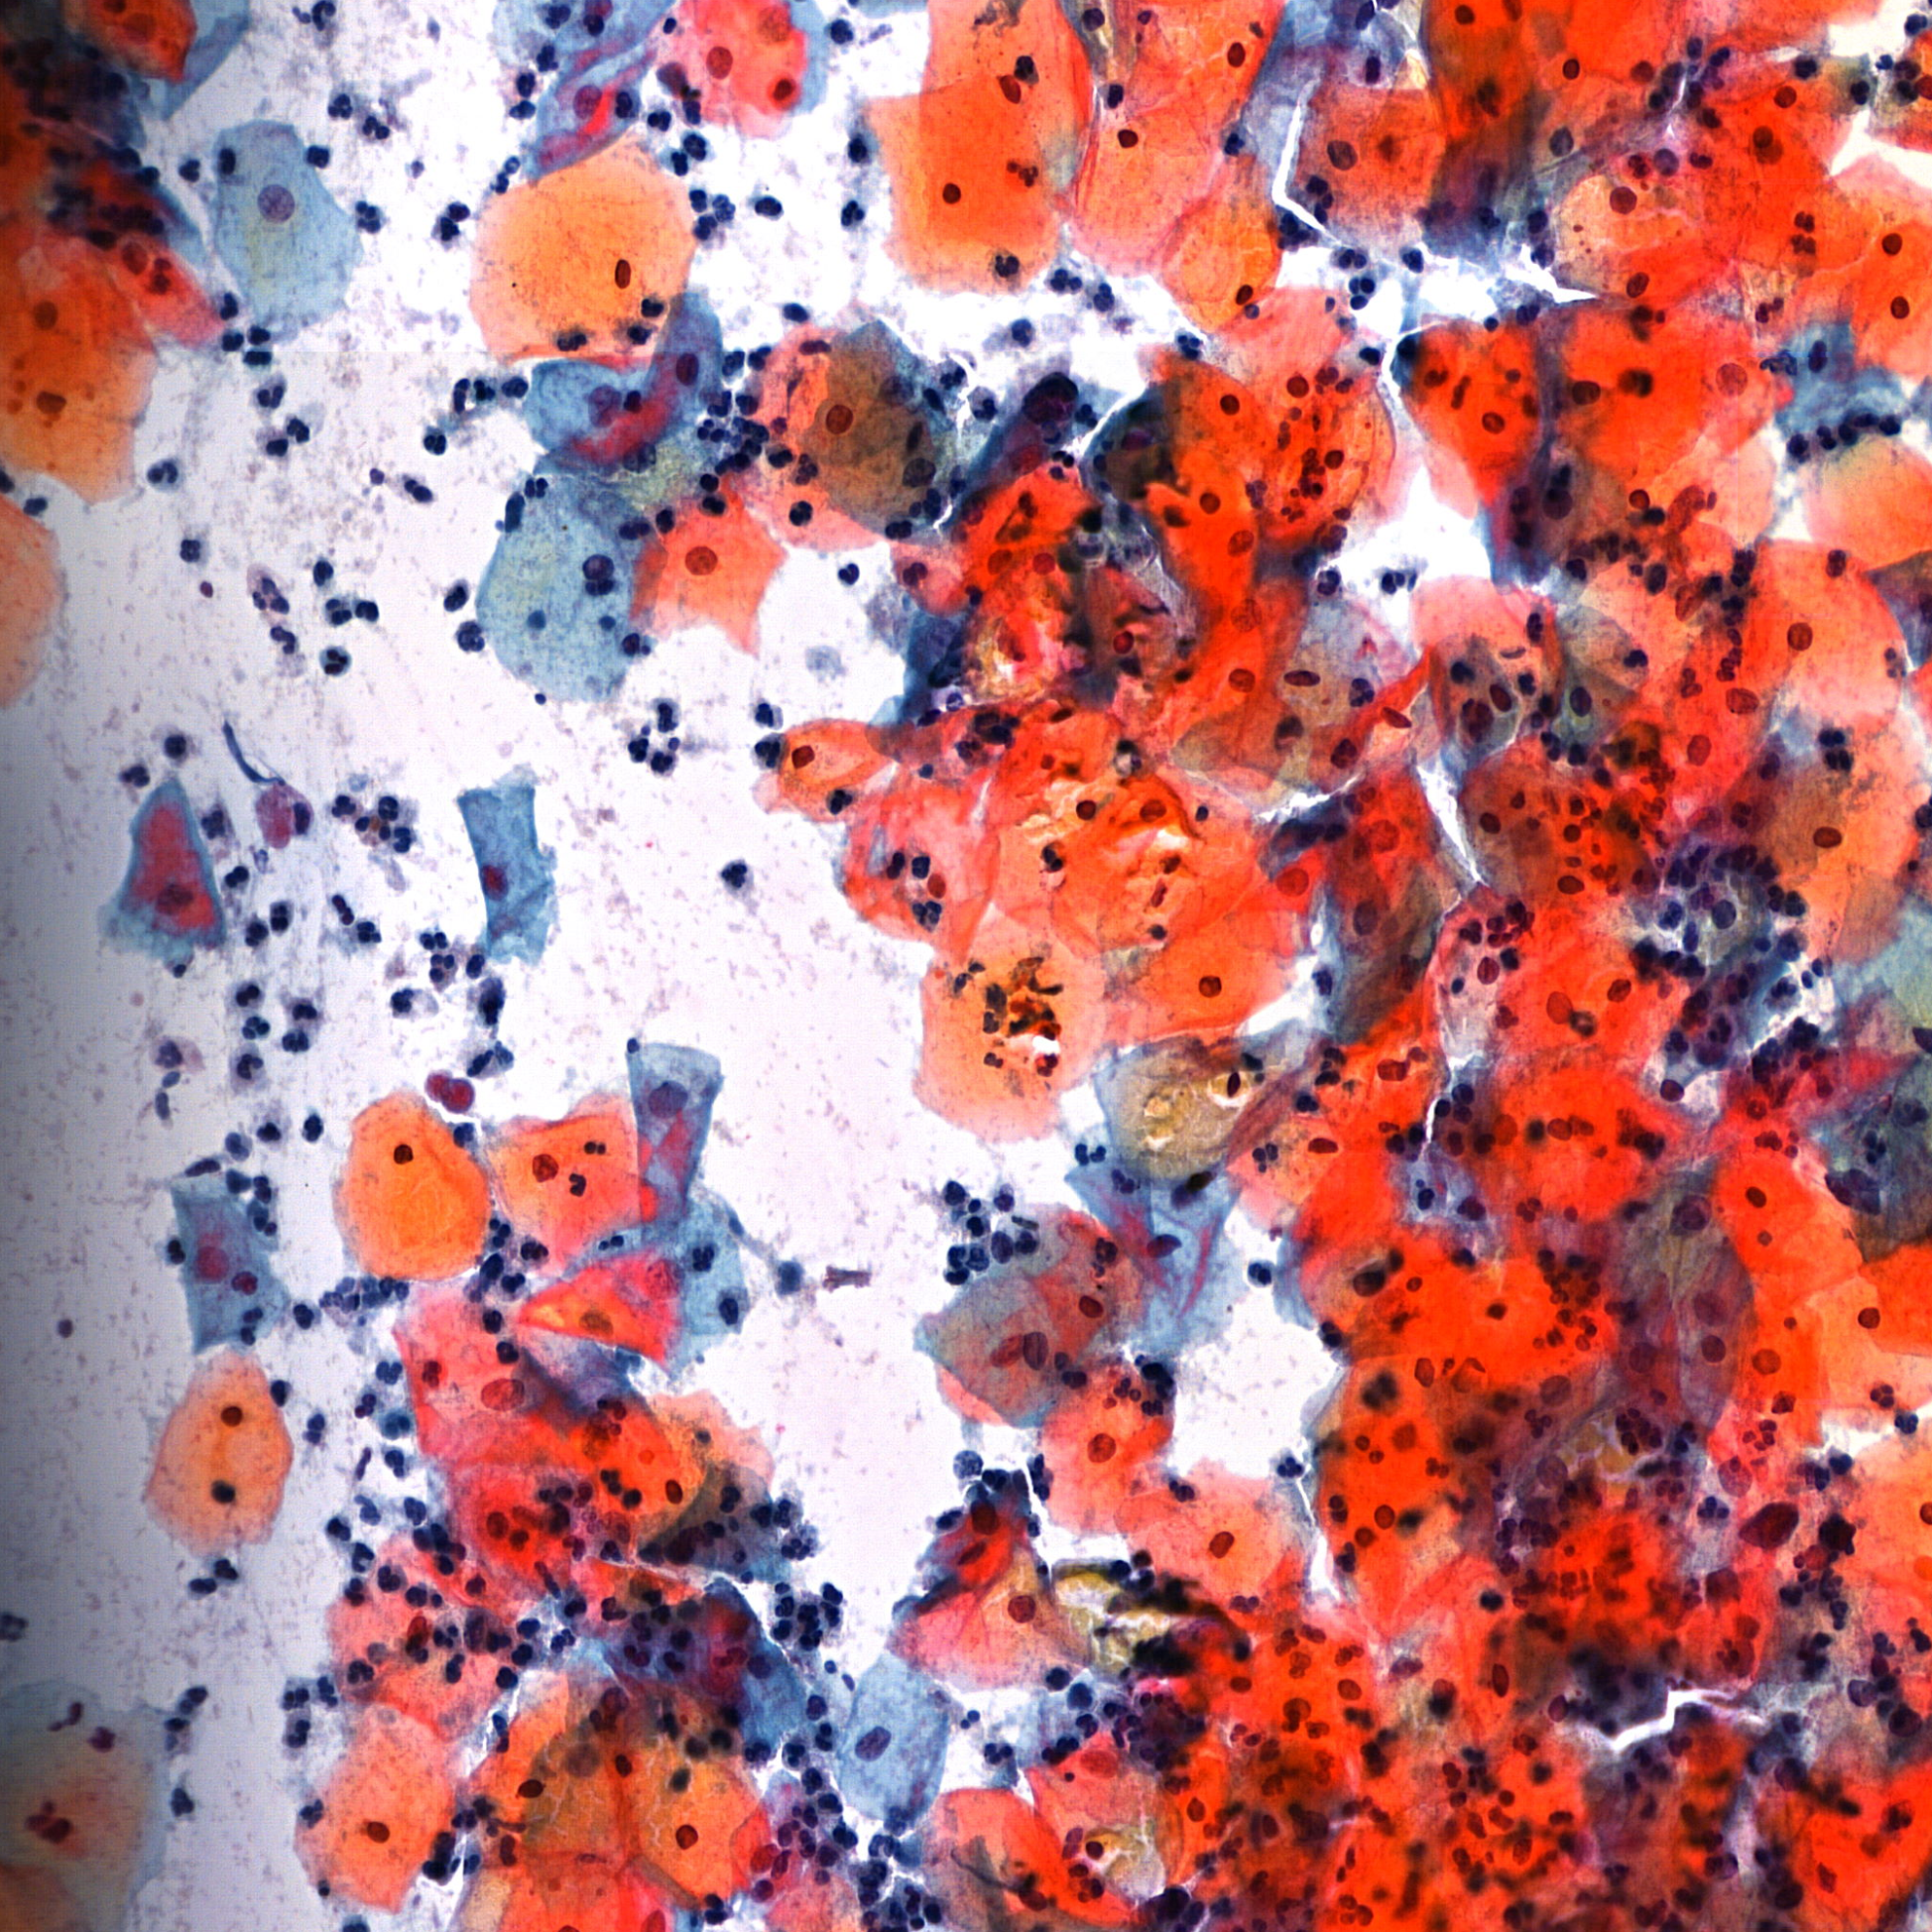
Digitized Pap smear, conventional preparation.
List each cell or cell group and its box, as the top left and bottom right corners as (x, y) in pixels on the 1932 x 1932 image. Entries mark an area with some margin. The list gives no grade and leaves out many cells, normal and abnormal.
1. Negative for intraepithelial lesion or malignancy (NILM): (102, 29), (451, 423)
2. Unsuitable for assessment: (960, 401), (1303, 806)
3. Negative for intraepithelial lesion or malignancy (NILM): (373, 687), (650, 1048)